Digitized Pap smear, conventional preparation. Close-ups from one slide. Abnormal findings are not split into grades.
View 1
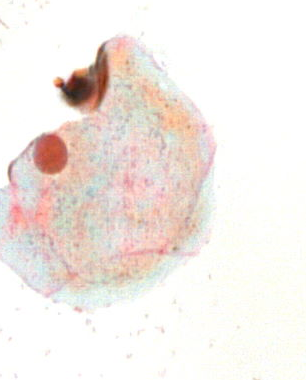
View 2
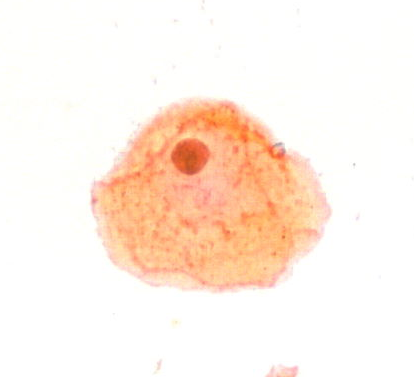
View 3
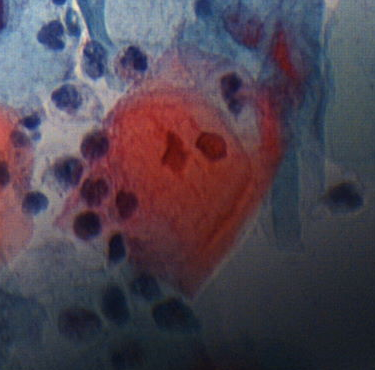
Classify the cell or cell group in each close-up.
View 1: normal cells (NILM)
View 2: normal cells (NILM)
View 3: normal cells (NILM)